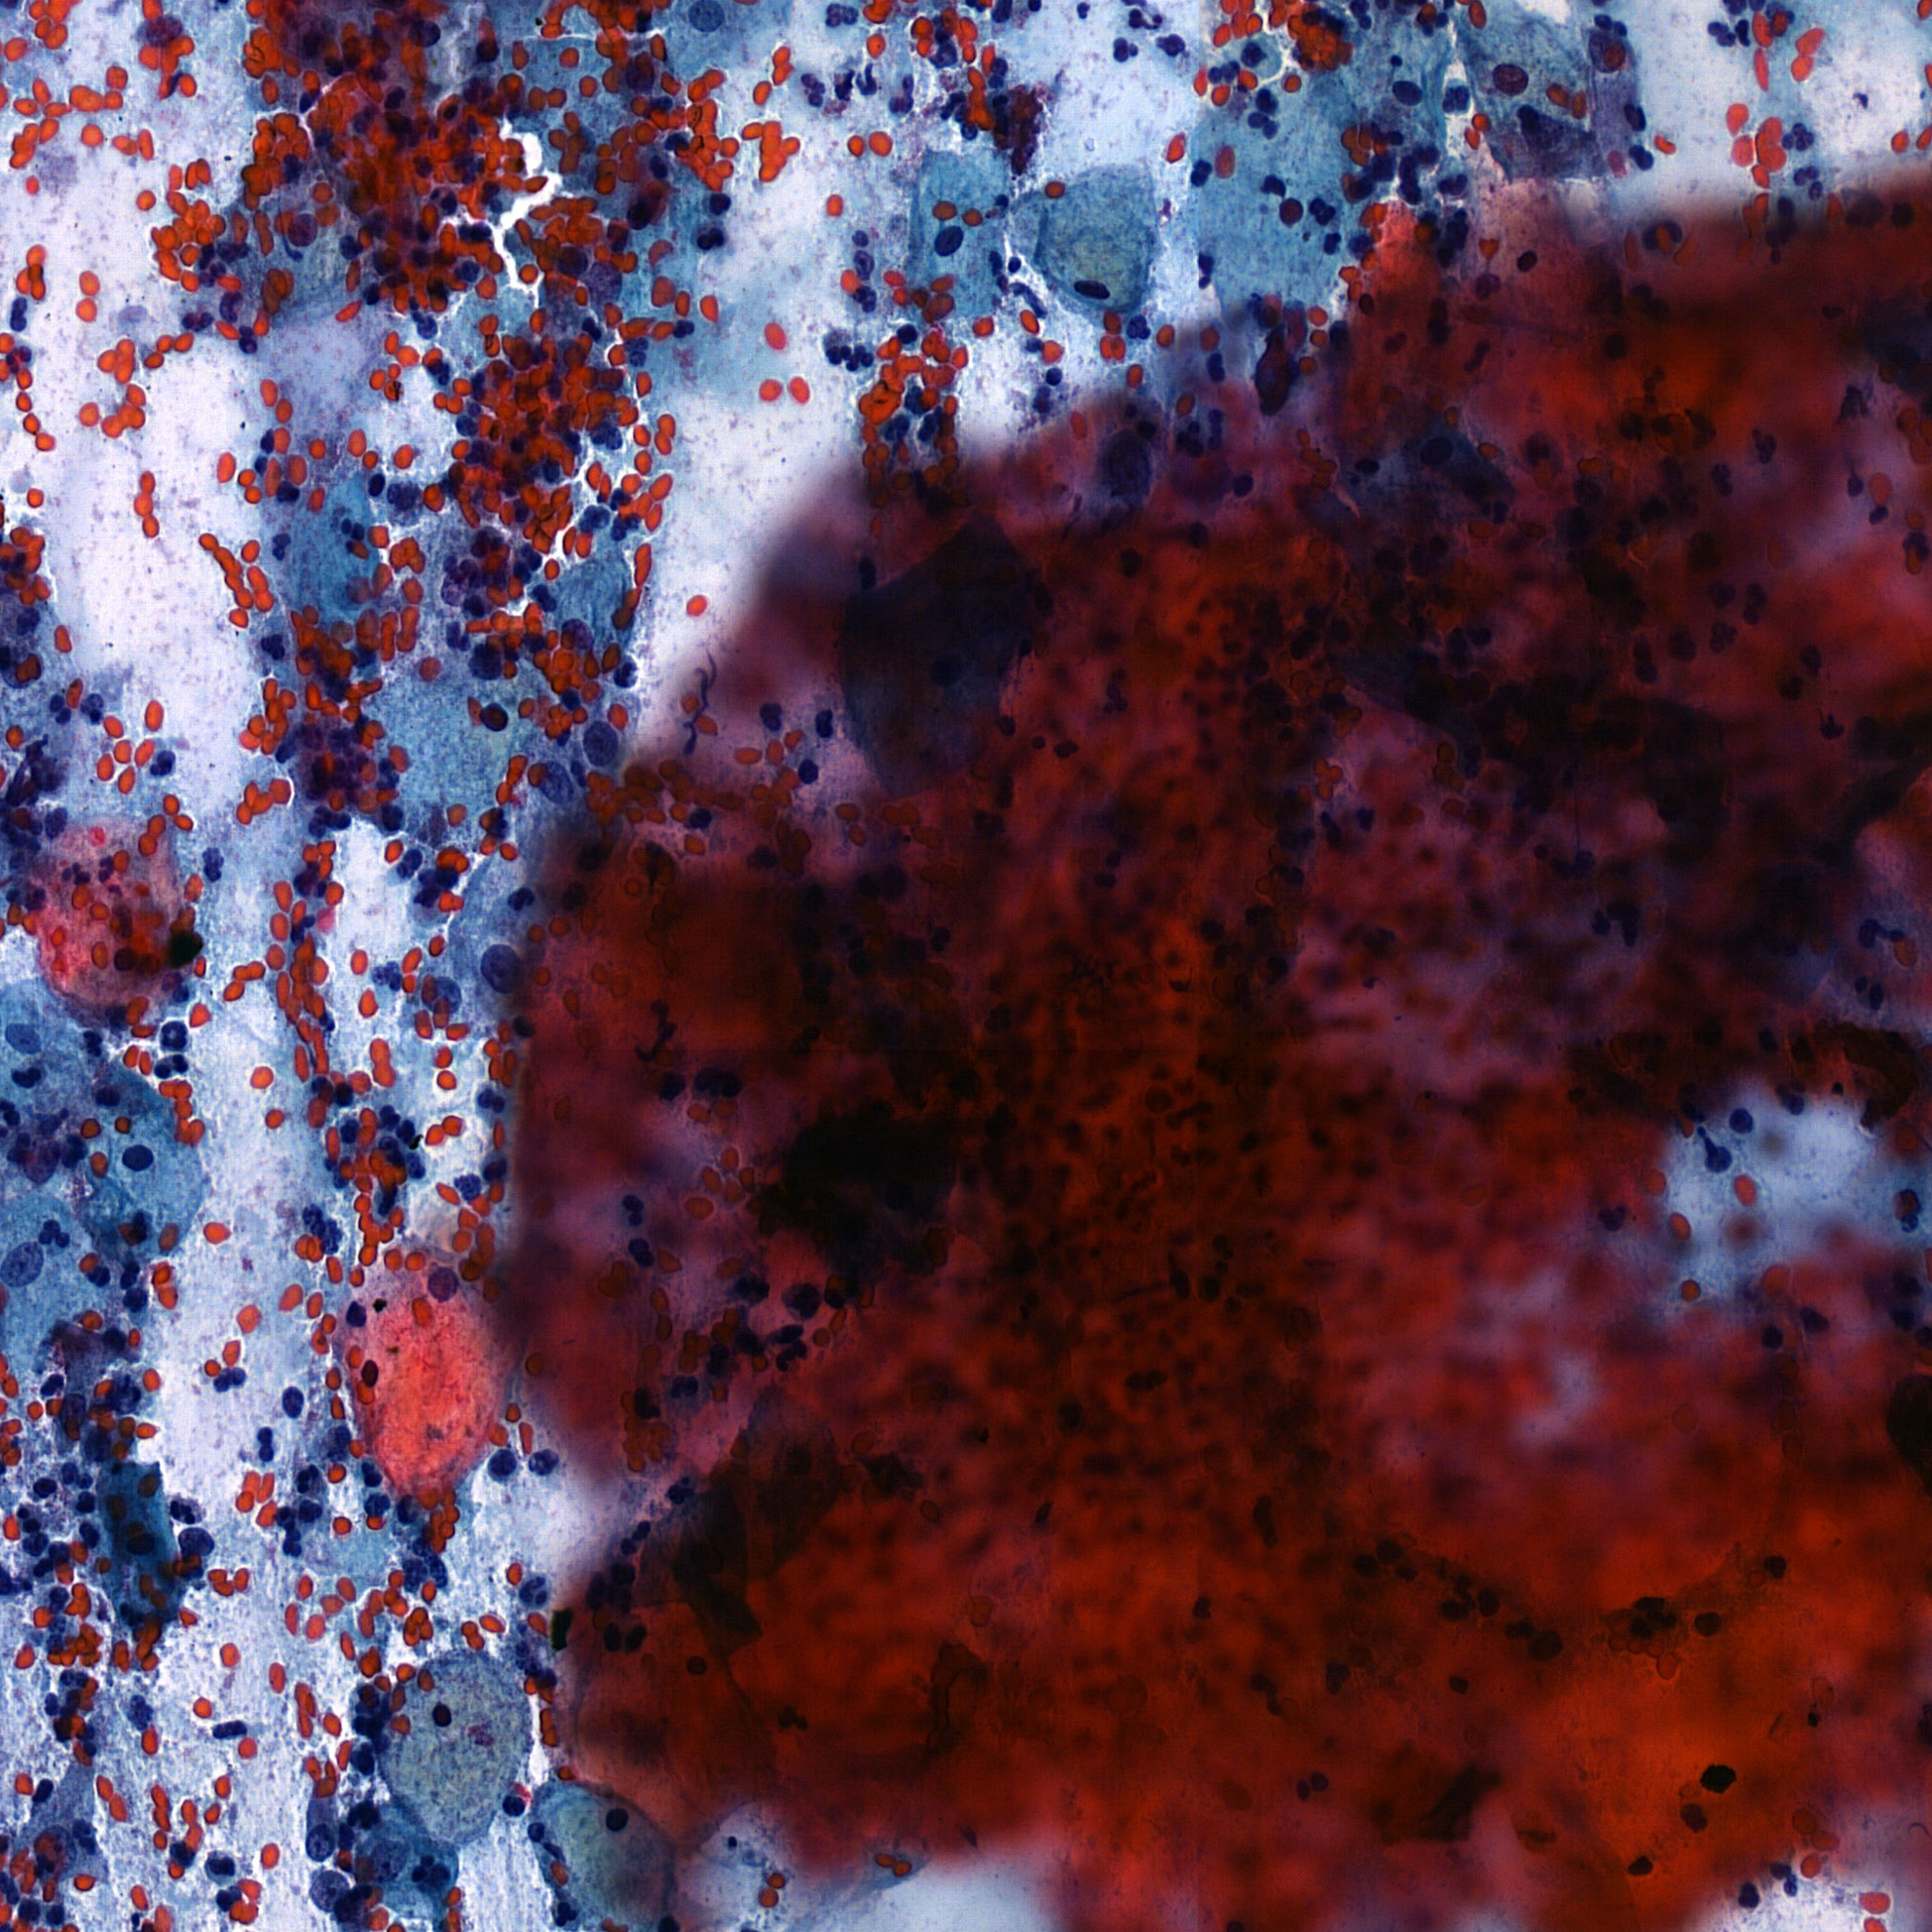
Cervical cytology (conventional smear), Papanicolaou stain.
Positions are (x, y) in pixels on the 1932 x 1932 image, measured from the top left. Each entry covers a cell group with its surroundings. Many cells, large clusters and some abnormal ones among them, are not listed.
Normal, NILM: (1532, 89); (401, 1411); (438, 1739); (568, 1851)
Not suitable for evaluation: (730, 30); (1341, 79); (11, 341); (317, 601); (128, 1727)